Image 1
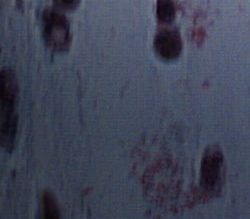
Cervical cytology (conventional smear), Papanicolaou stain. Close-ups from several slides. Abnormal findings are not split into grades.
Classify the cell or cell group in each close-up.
Not suitable for evaluation.
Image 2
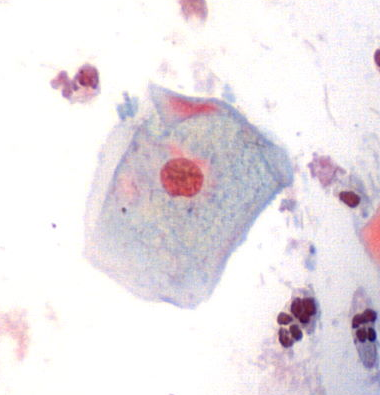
Interpretation: normal cells (NILM).
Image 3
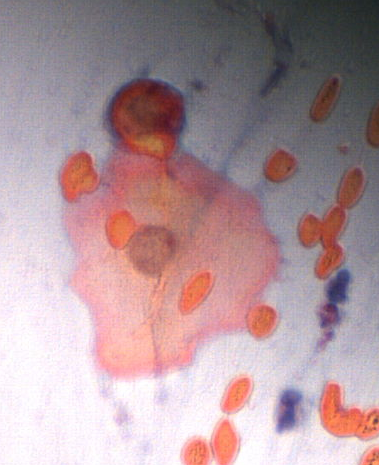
Interpretation: epithelial cell abnormality.
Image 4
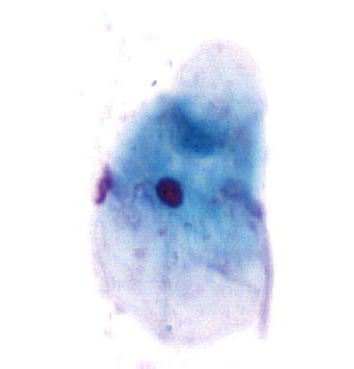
Seen here: normal cells (NILM).
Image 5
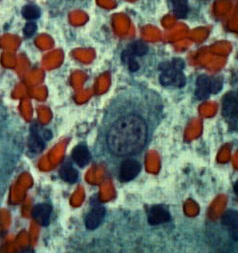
Interpretation: not suitable for evaluation.
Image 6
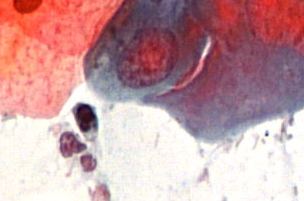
Interpretation: epithelial cell abnormality.
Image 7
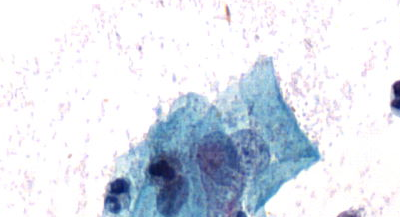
Read as normal cells (NILM).
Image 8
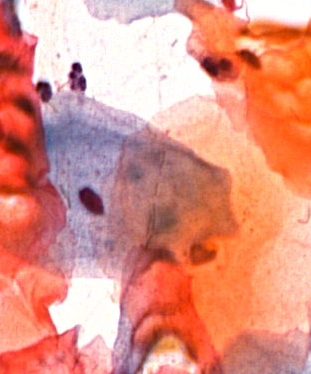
Seen here: normal cells (NILM).